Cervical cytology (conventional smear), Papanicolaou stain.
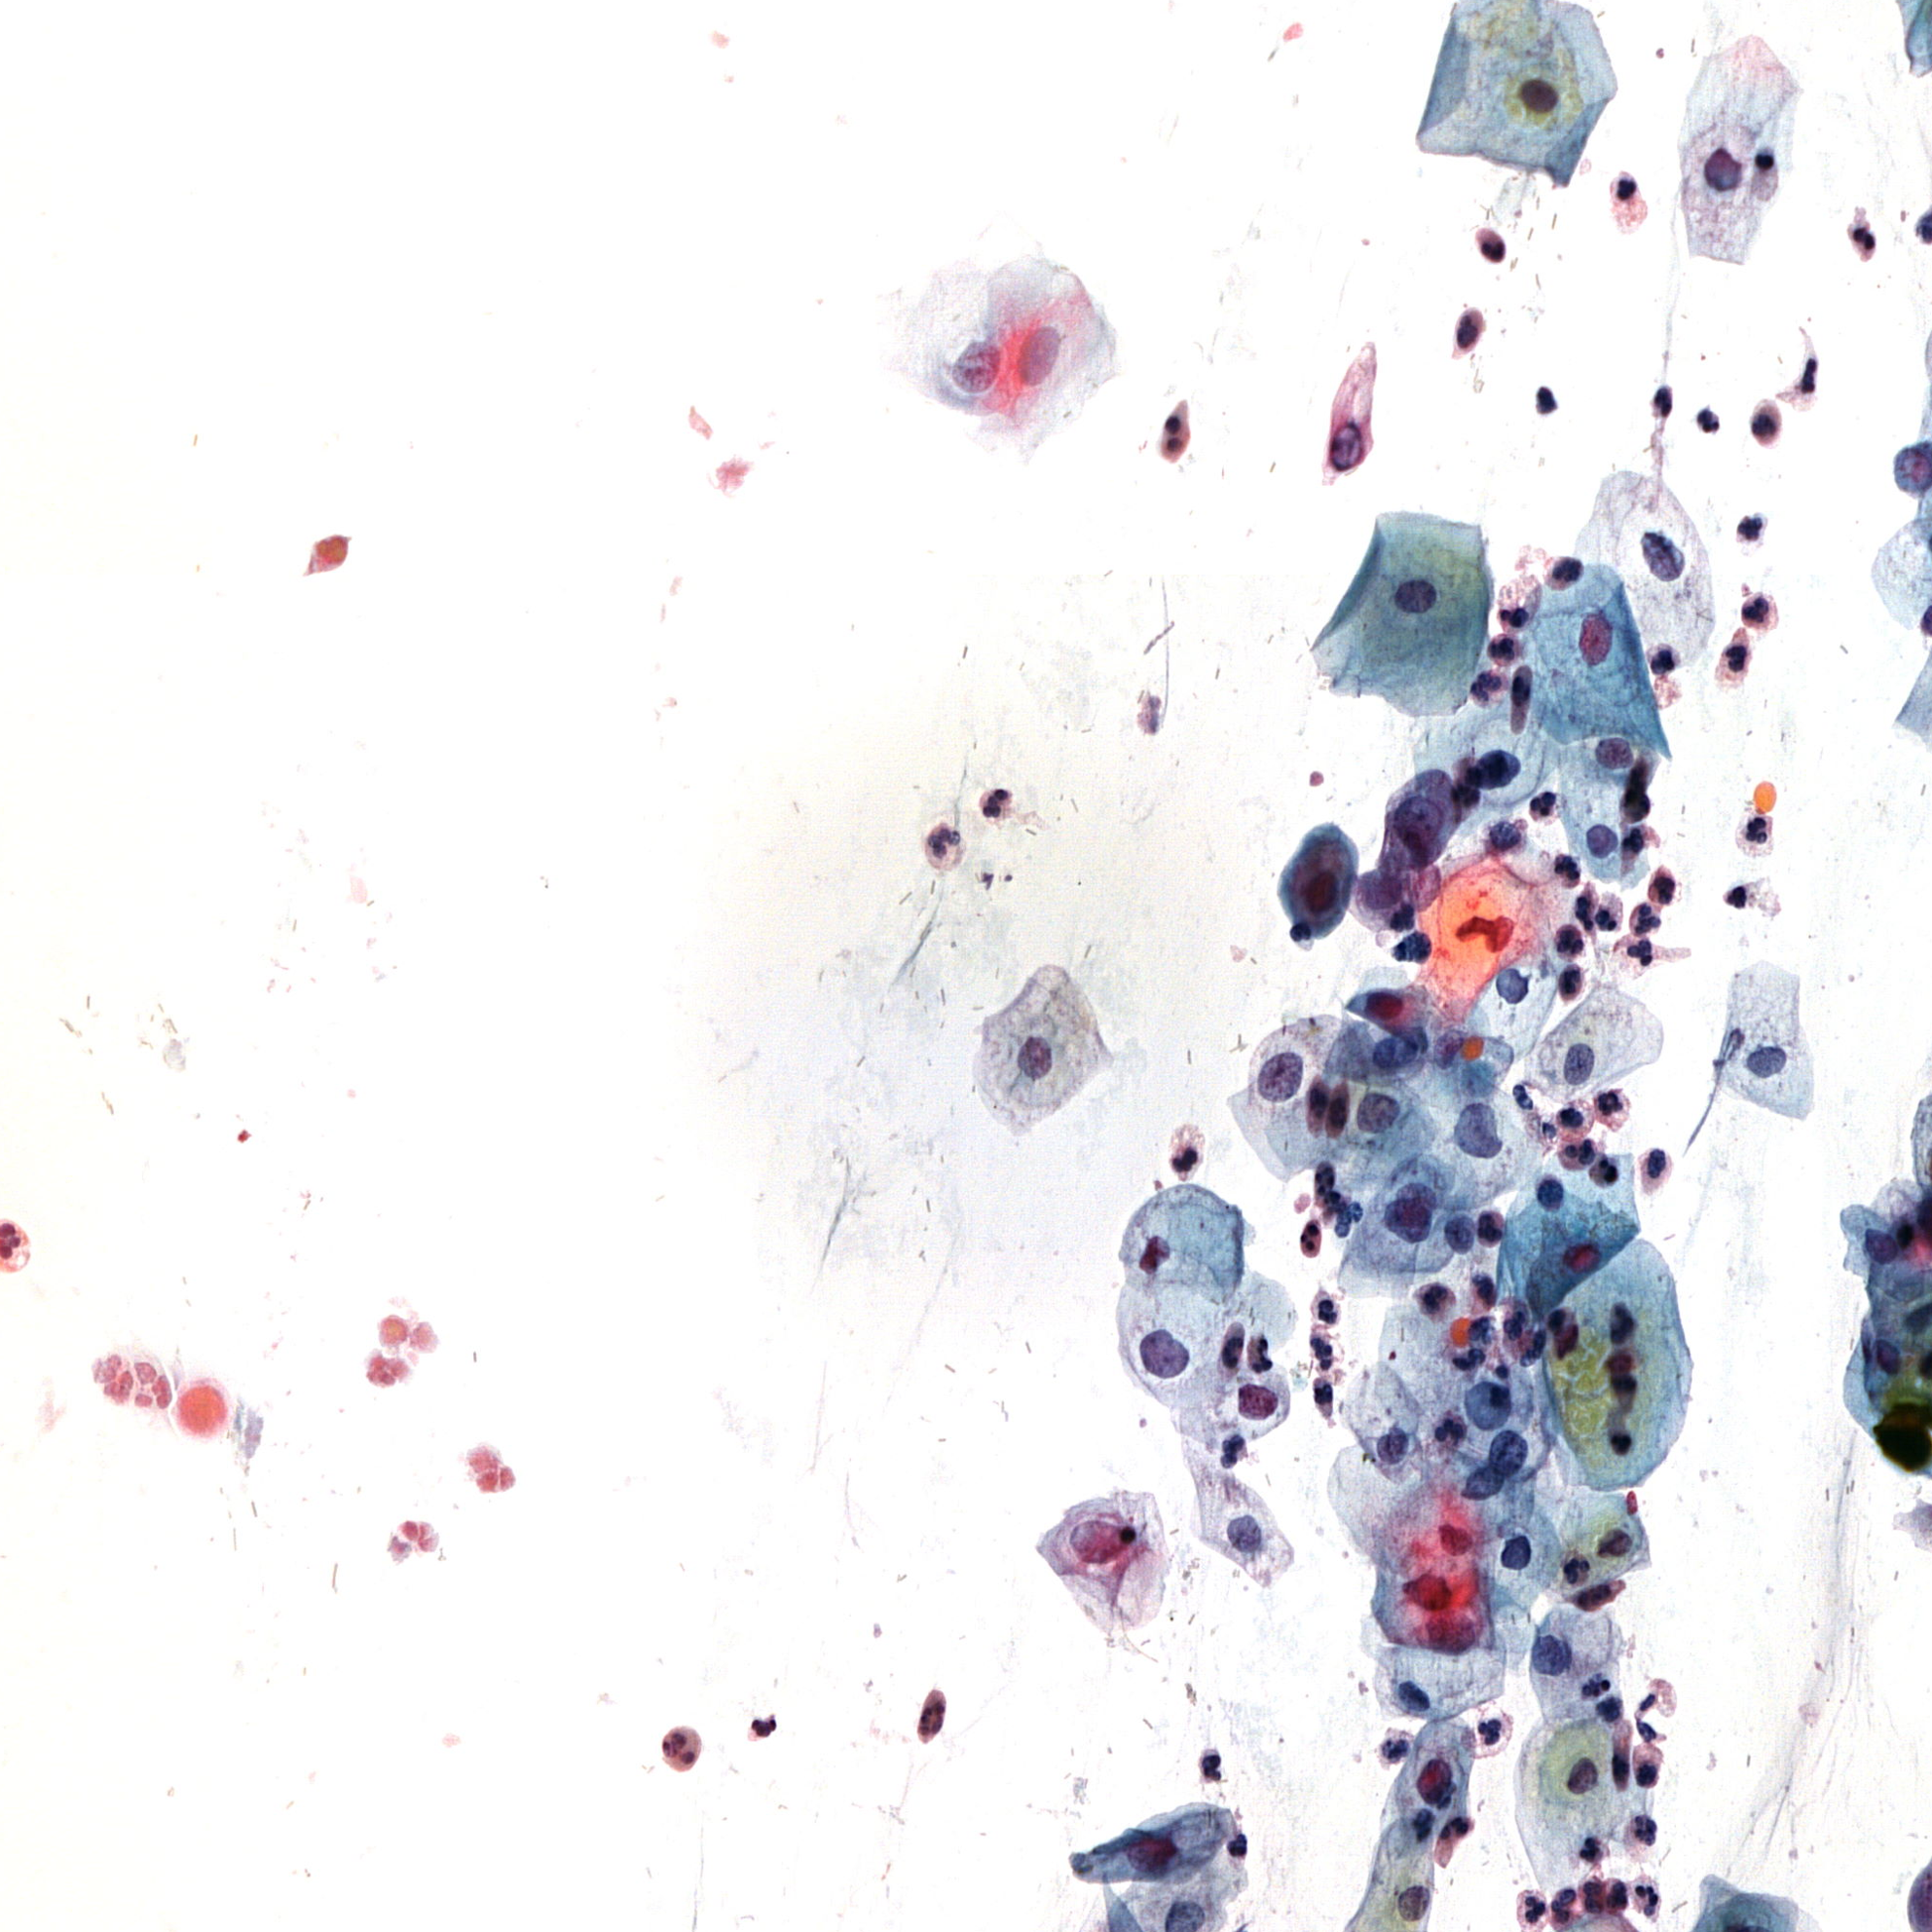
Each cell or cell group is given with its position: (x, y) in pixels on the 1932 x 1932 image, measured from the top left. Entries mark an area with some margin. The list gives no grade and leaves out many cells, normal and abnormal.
No epithelial abnormality (NILM): (1017, 348); (1404, 612); (1580, 668); (1577, 1671)